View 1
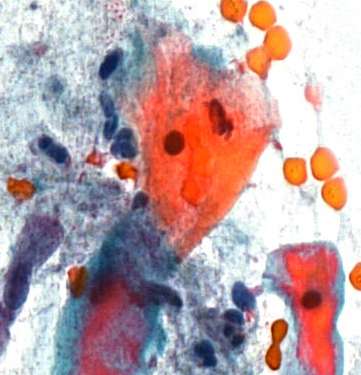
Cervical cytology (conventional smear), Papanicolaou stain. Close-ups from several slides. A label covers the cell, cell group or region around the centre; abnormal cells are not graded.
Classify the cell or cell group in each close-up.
Seen here: negative for intraepithelial lesion or malignancy (NILM).
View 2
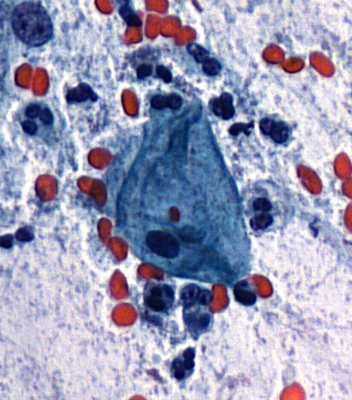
Seen here: negative for intraepithelial lesion or malignancy (NILM).
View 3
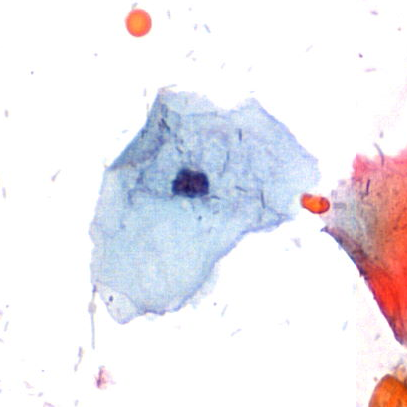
Negative for intraepithelial lesion or malignancy (NILM).
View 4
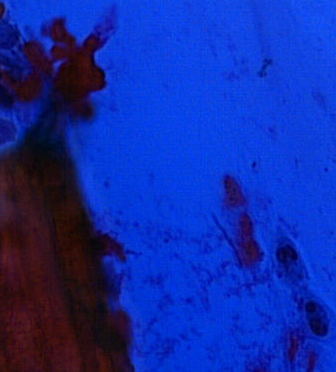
Seen here: unsuitable for assessment.
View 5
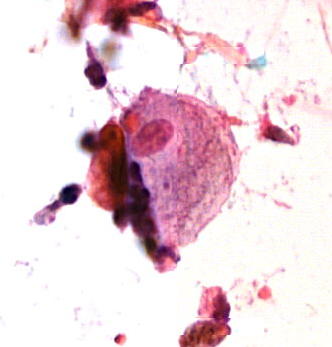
Classified as negative for intraepithelial lesion or malignancy (NILM).
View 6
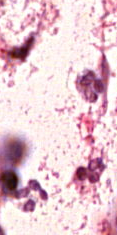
Interpretation: unsuitable for assessment.